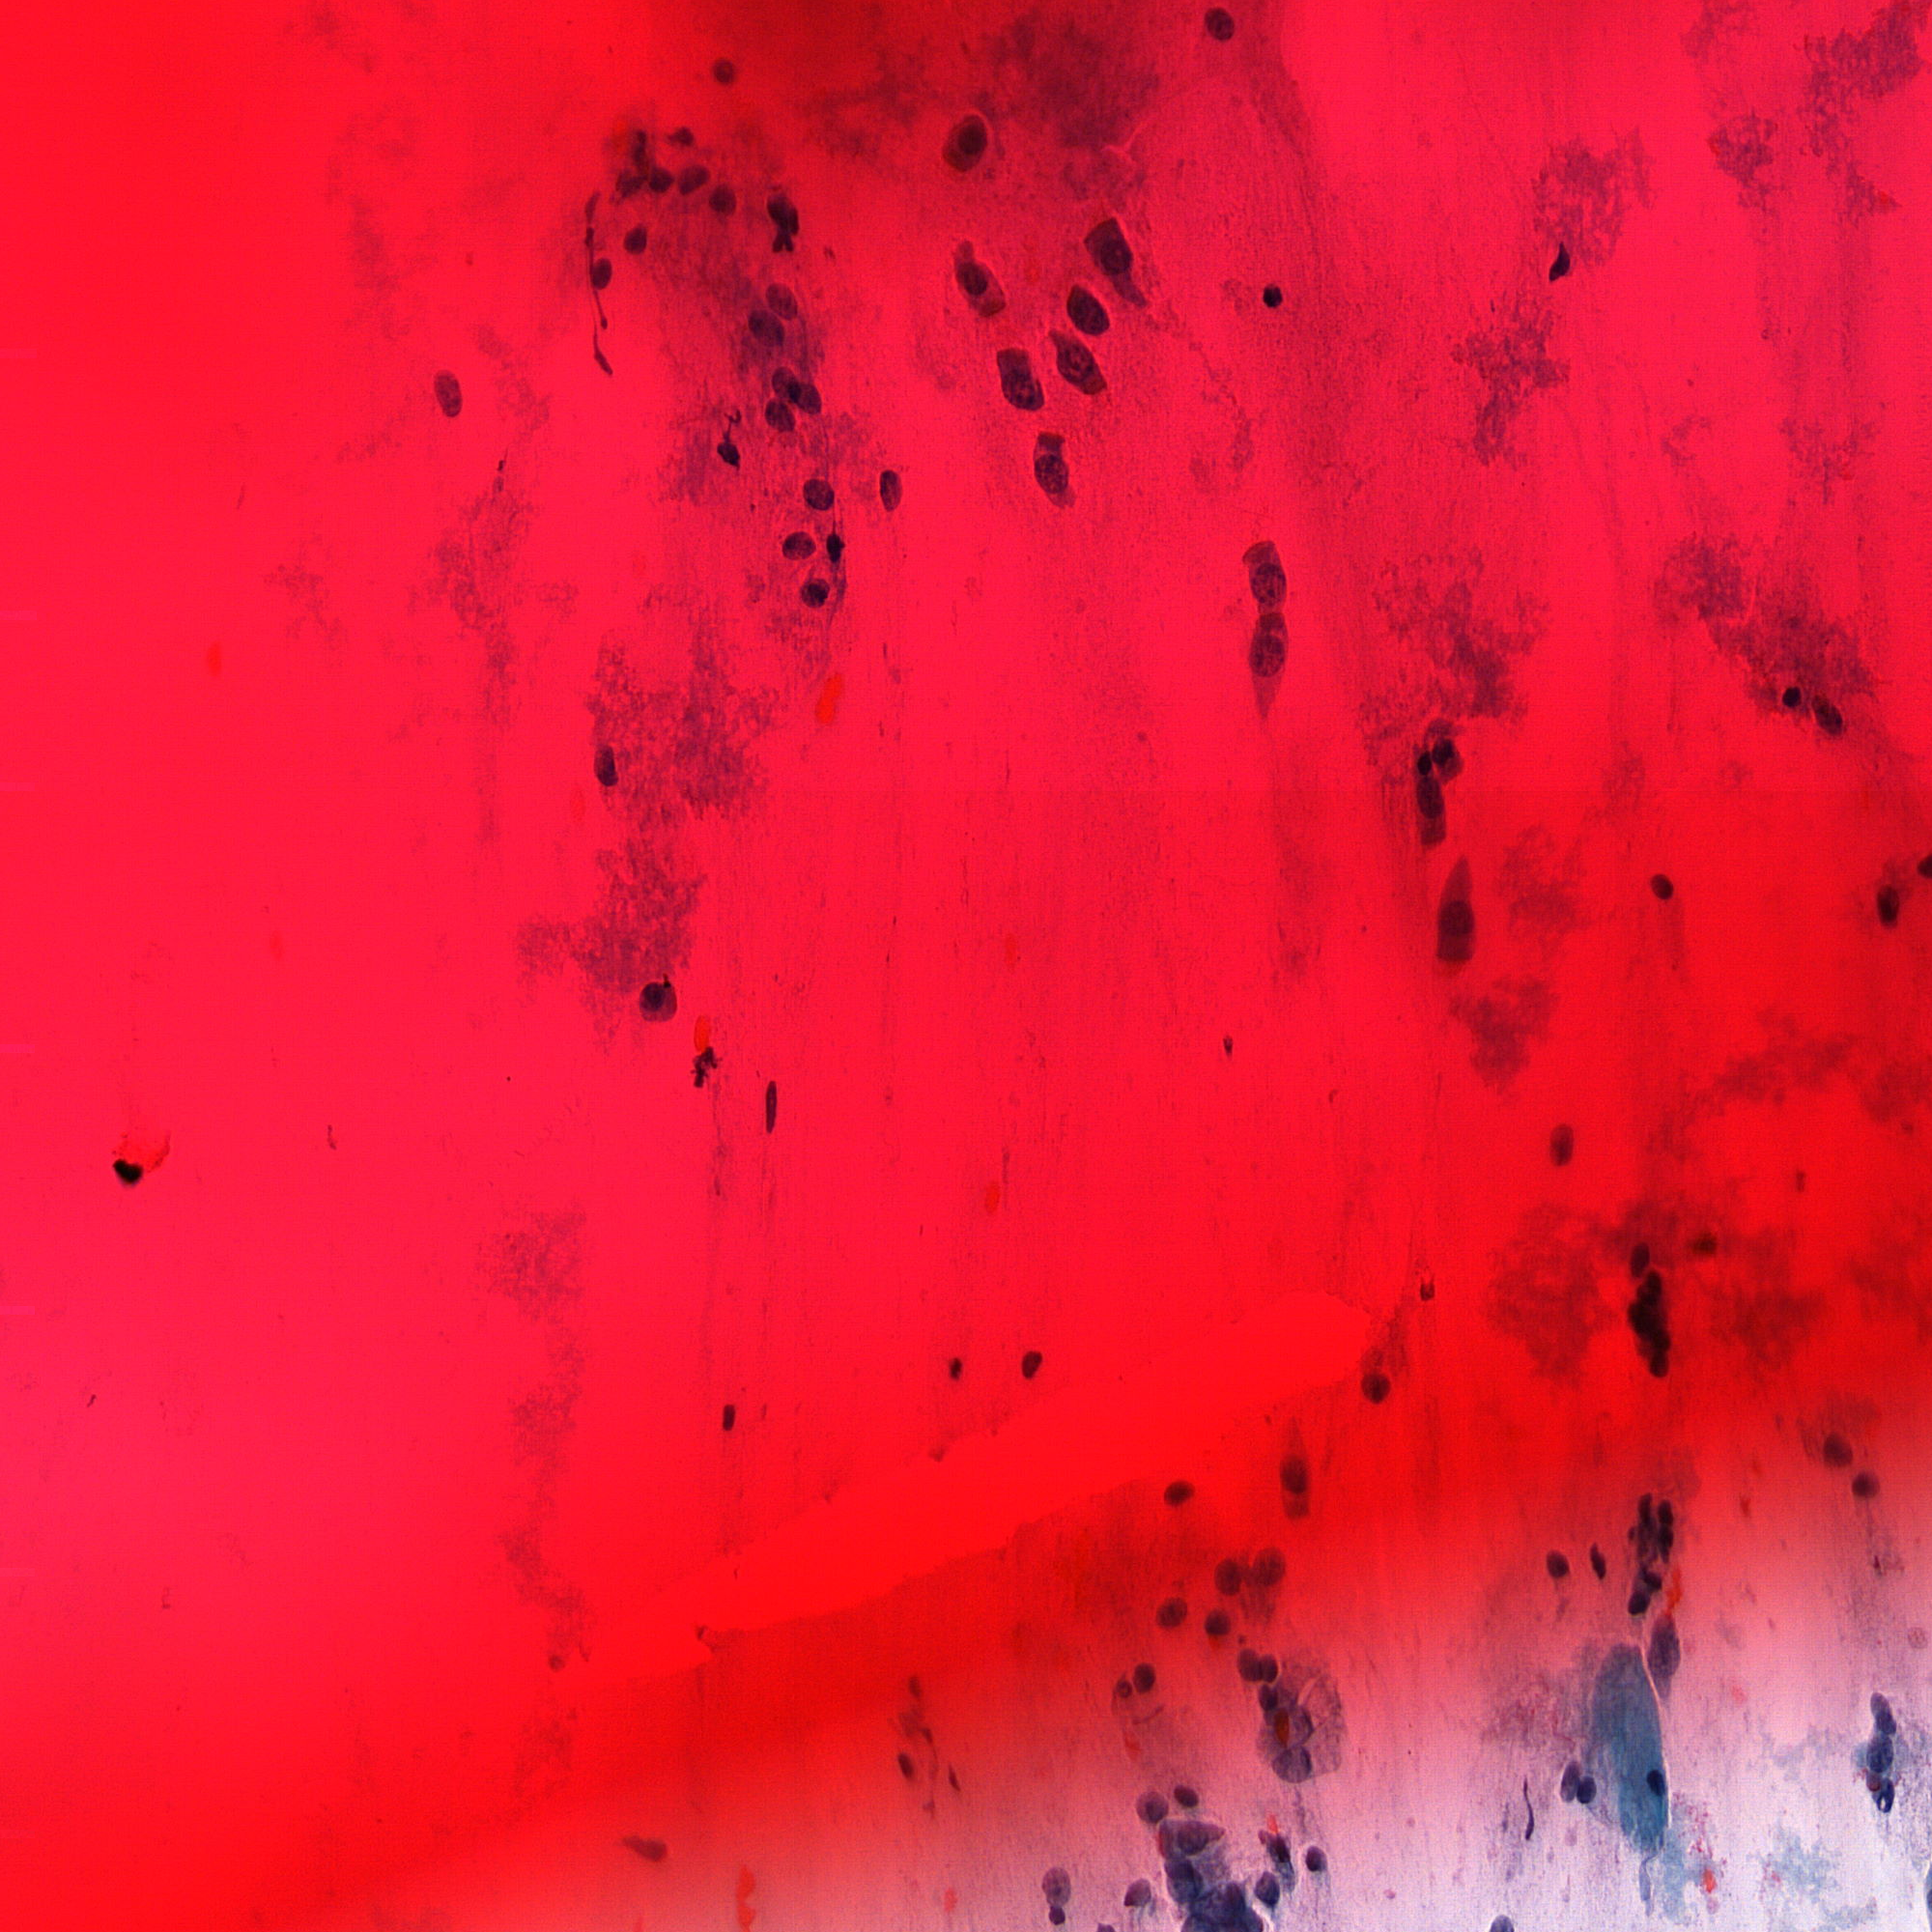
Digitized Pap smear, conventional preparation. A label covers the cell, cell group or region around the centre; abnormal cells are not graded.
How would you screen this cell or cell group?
Interpretation: unsuitable for assessment.